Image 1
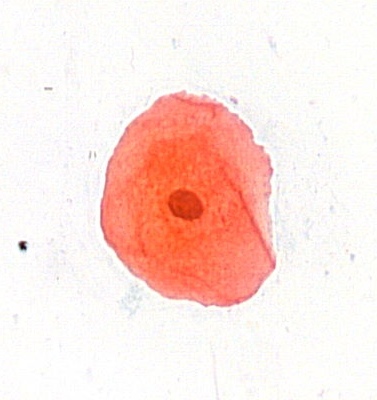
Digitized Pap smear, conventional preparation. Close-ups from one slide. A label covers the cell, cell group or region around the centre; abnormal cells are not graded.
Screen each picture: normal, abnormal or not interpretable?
Interpretation: normal, NILM.
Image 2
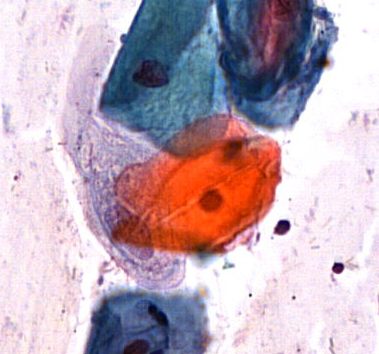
Interpretation: normal, NILM.
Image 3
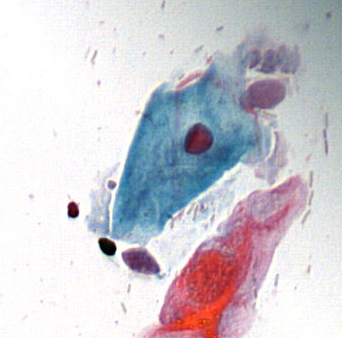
Seen here: normal, NILM.